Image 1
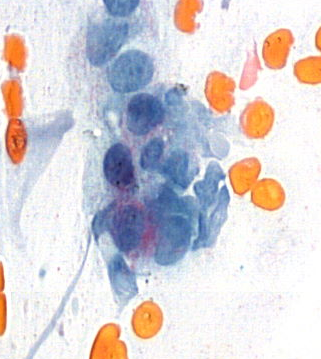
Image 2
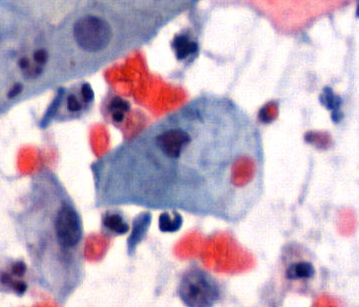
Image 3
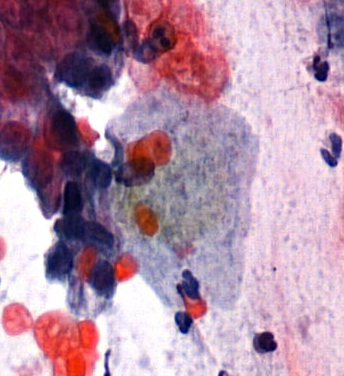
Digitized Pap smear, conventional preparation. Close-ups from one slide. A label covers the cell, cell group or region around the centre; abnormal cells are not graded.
Image 1: epithelial cell abnormality
Image 2: negative for intraepithelial lesion or malignancy (NILM)
Image 3: negative for intraepithelial lesion or malignancy (NILM)